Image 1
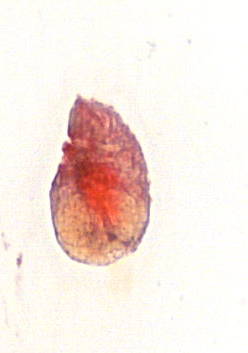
Digitized Pap smear, conventional preparation.
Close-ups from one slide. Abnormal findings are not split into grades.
Read as unsuitable for assessment.
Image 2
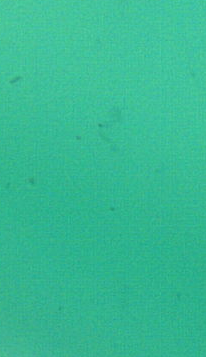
Read as unsuitable for assessment.
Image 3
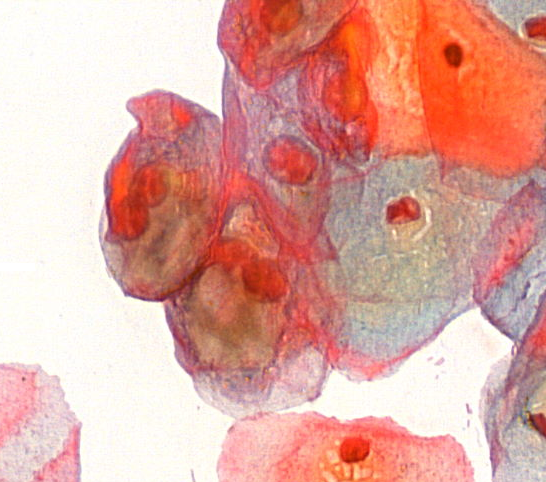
Interpretation: epithelial cell abnormality.
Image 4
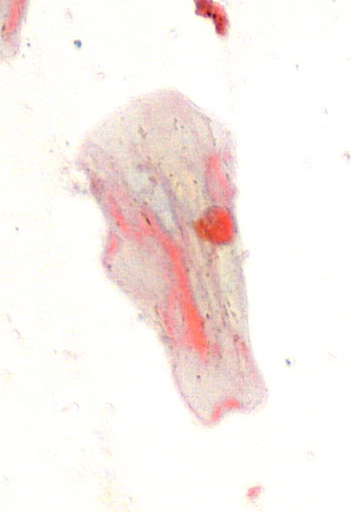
Read as unsuitable for assessment.
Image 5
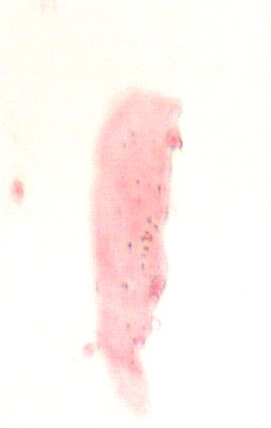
Unsuitable for assessment.